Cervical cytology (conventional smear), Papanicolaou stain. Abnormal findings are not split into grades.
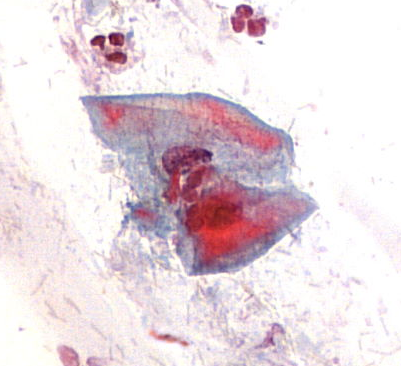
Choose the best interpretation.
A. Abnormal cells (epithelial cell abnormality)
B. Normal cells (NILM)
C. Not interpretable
B. Normal cells (NILM)